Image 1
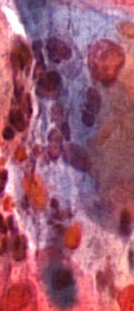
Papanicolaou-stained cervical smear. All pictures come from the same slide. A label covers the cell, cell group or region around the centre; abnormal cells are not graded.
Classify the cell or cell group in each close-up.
Interpretation: abnormal epithelial cells.
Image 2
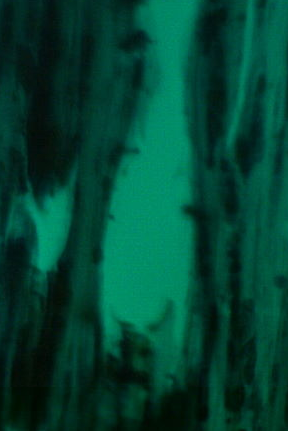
Seen here: not interpretable.
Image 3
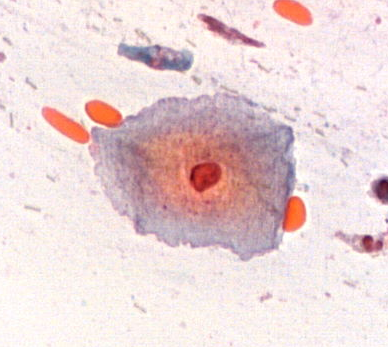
Seen here: negative for intraepithelial lesion or malignancy (NILM).
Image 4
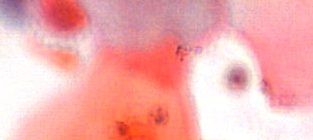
Not interpretable.
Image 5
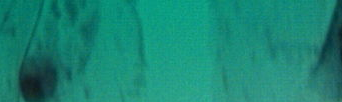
Classified as not interpretable.
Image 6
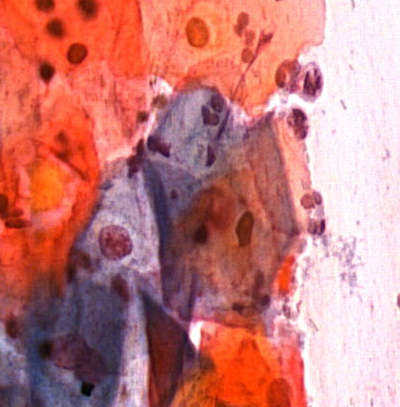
Negative for intraepithelial lesion or malignancy (NILM).